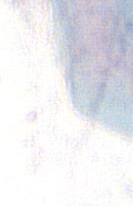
Papanicolaou-stained cervical smear.
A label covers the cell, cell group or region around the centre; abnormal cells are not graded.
Read as unsuitable for assessment.